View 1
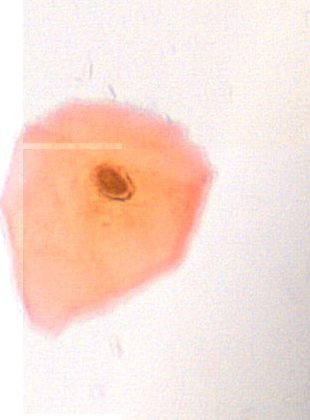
Cervical cytology (conventional smear), Papanicolaou stain.
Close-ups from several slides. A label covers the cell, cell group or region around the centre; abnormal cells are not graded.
Screening result: no epithelial abnormality (NILM)
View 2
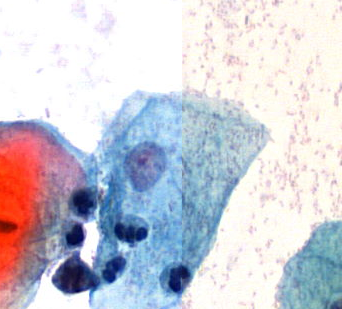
Screening result: no epithelial abnormality (NILM)
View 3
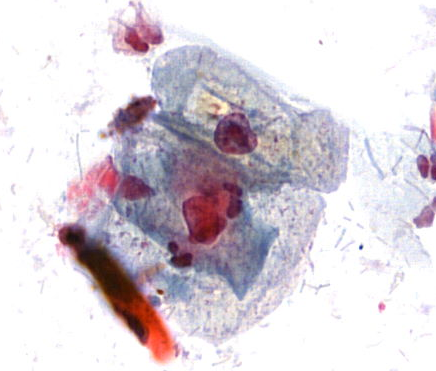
Screening result: abnormal epithelial cells
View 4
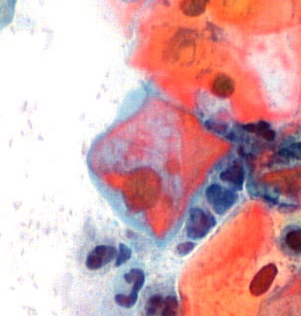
Screening result: no epithelial abnormality (NILM)